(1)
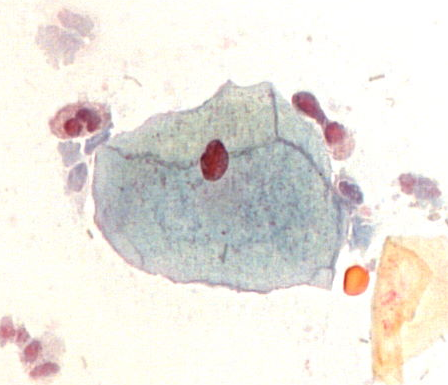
Cervical cytology (conventional smear), Papanicolaou stain.
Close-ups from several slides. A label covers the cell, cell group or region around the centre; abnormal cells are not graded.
{"screening_result": "normal cells (NILM)"}
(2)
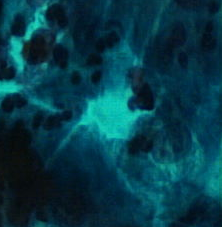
{"screening_result": "not interpretable"}
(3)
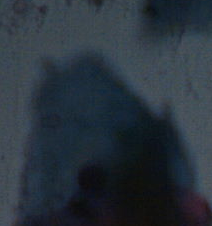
{"screening_result": "not interpretable"}
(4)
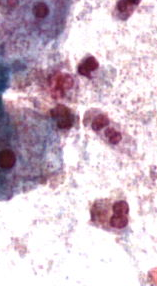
{"screening_result": "not interpretable"}
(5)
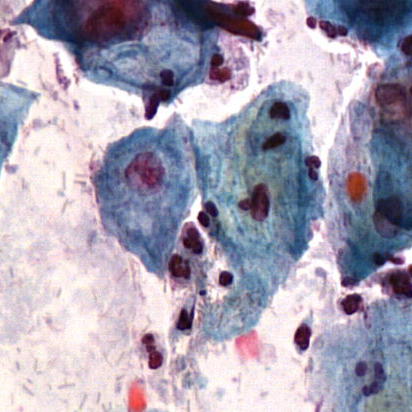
{"screening_result": "normal cells (NILM)"}